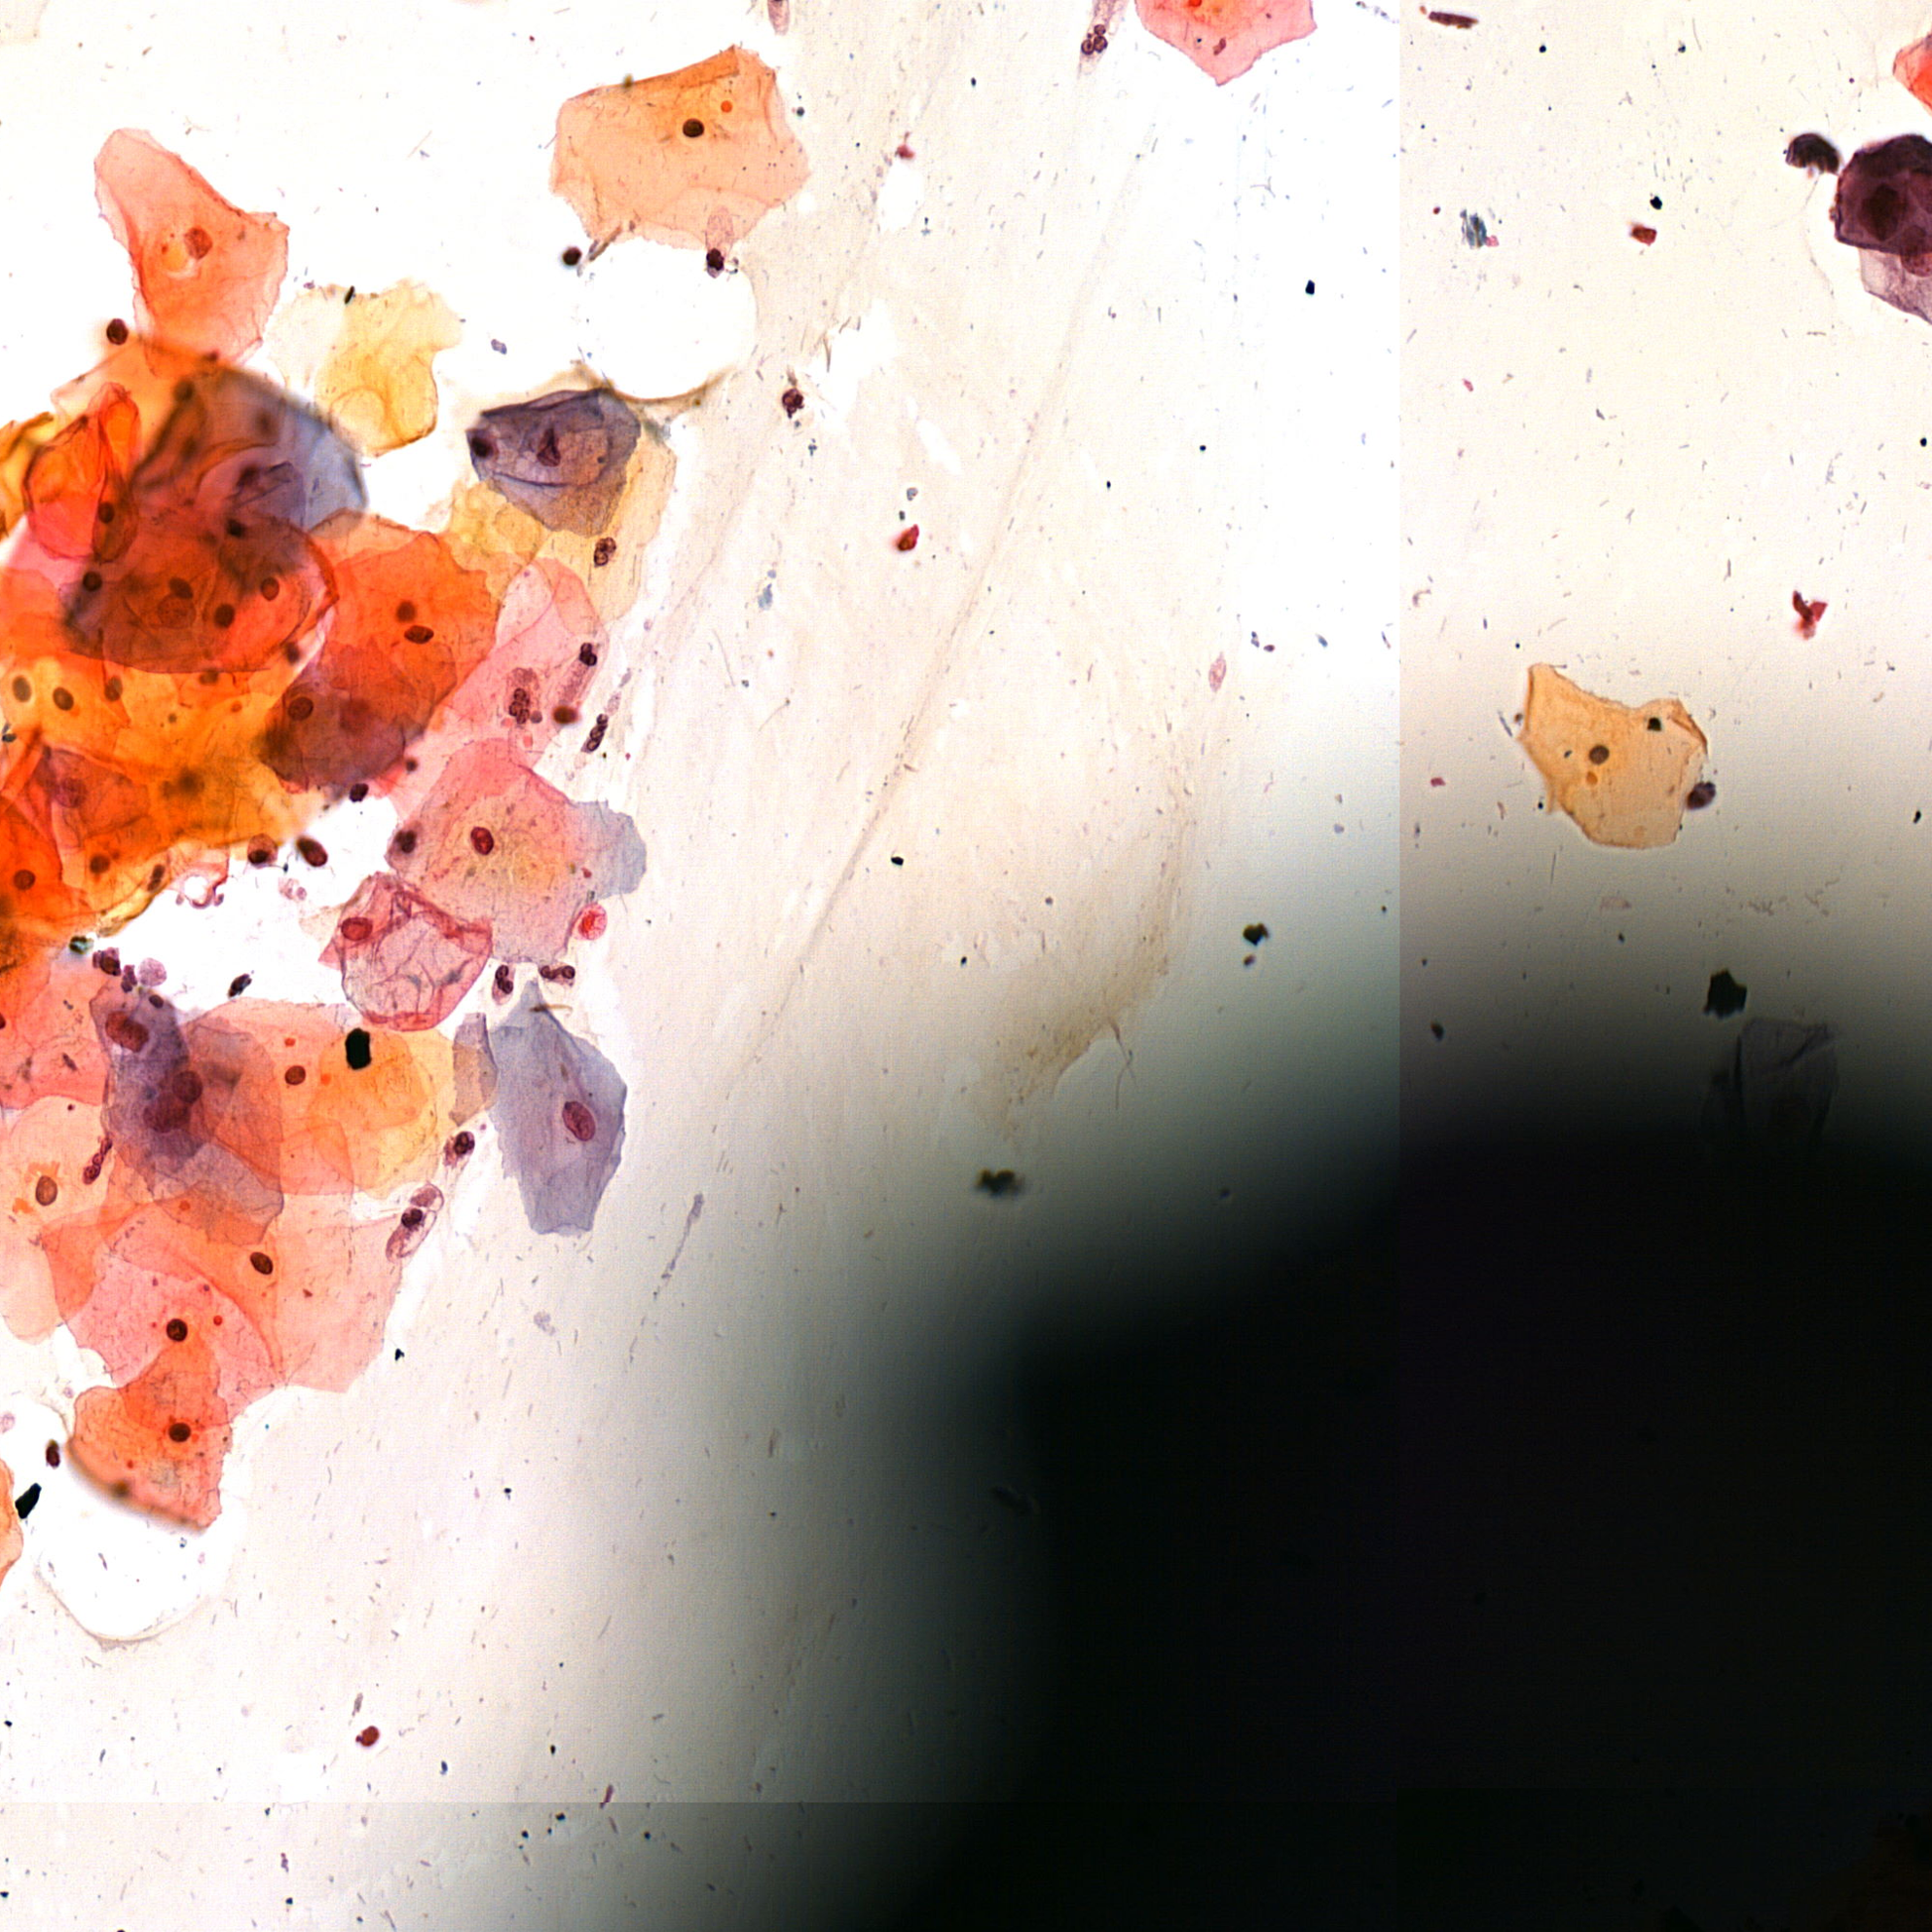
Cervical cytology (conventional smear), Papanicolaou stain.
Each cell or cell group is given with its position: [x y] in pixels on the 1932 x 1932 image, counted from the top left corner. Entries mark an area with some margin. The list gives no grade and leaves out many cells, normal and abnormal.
Epithelial cell abnormality at [1889 226]
No epithelial abnormality (NILM) at [558 452]
No epithelial abnormality (NILM) at [288 473]
No epithelial abnormality (NILM) at [541 1118]